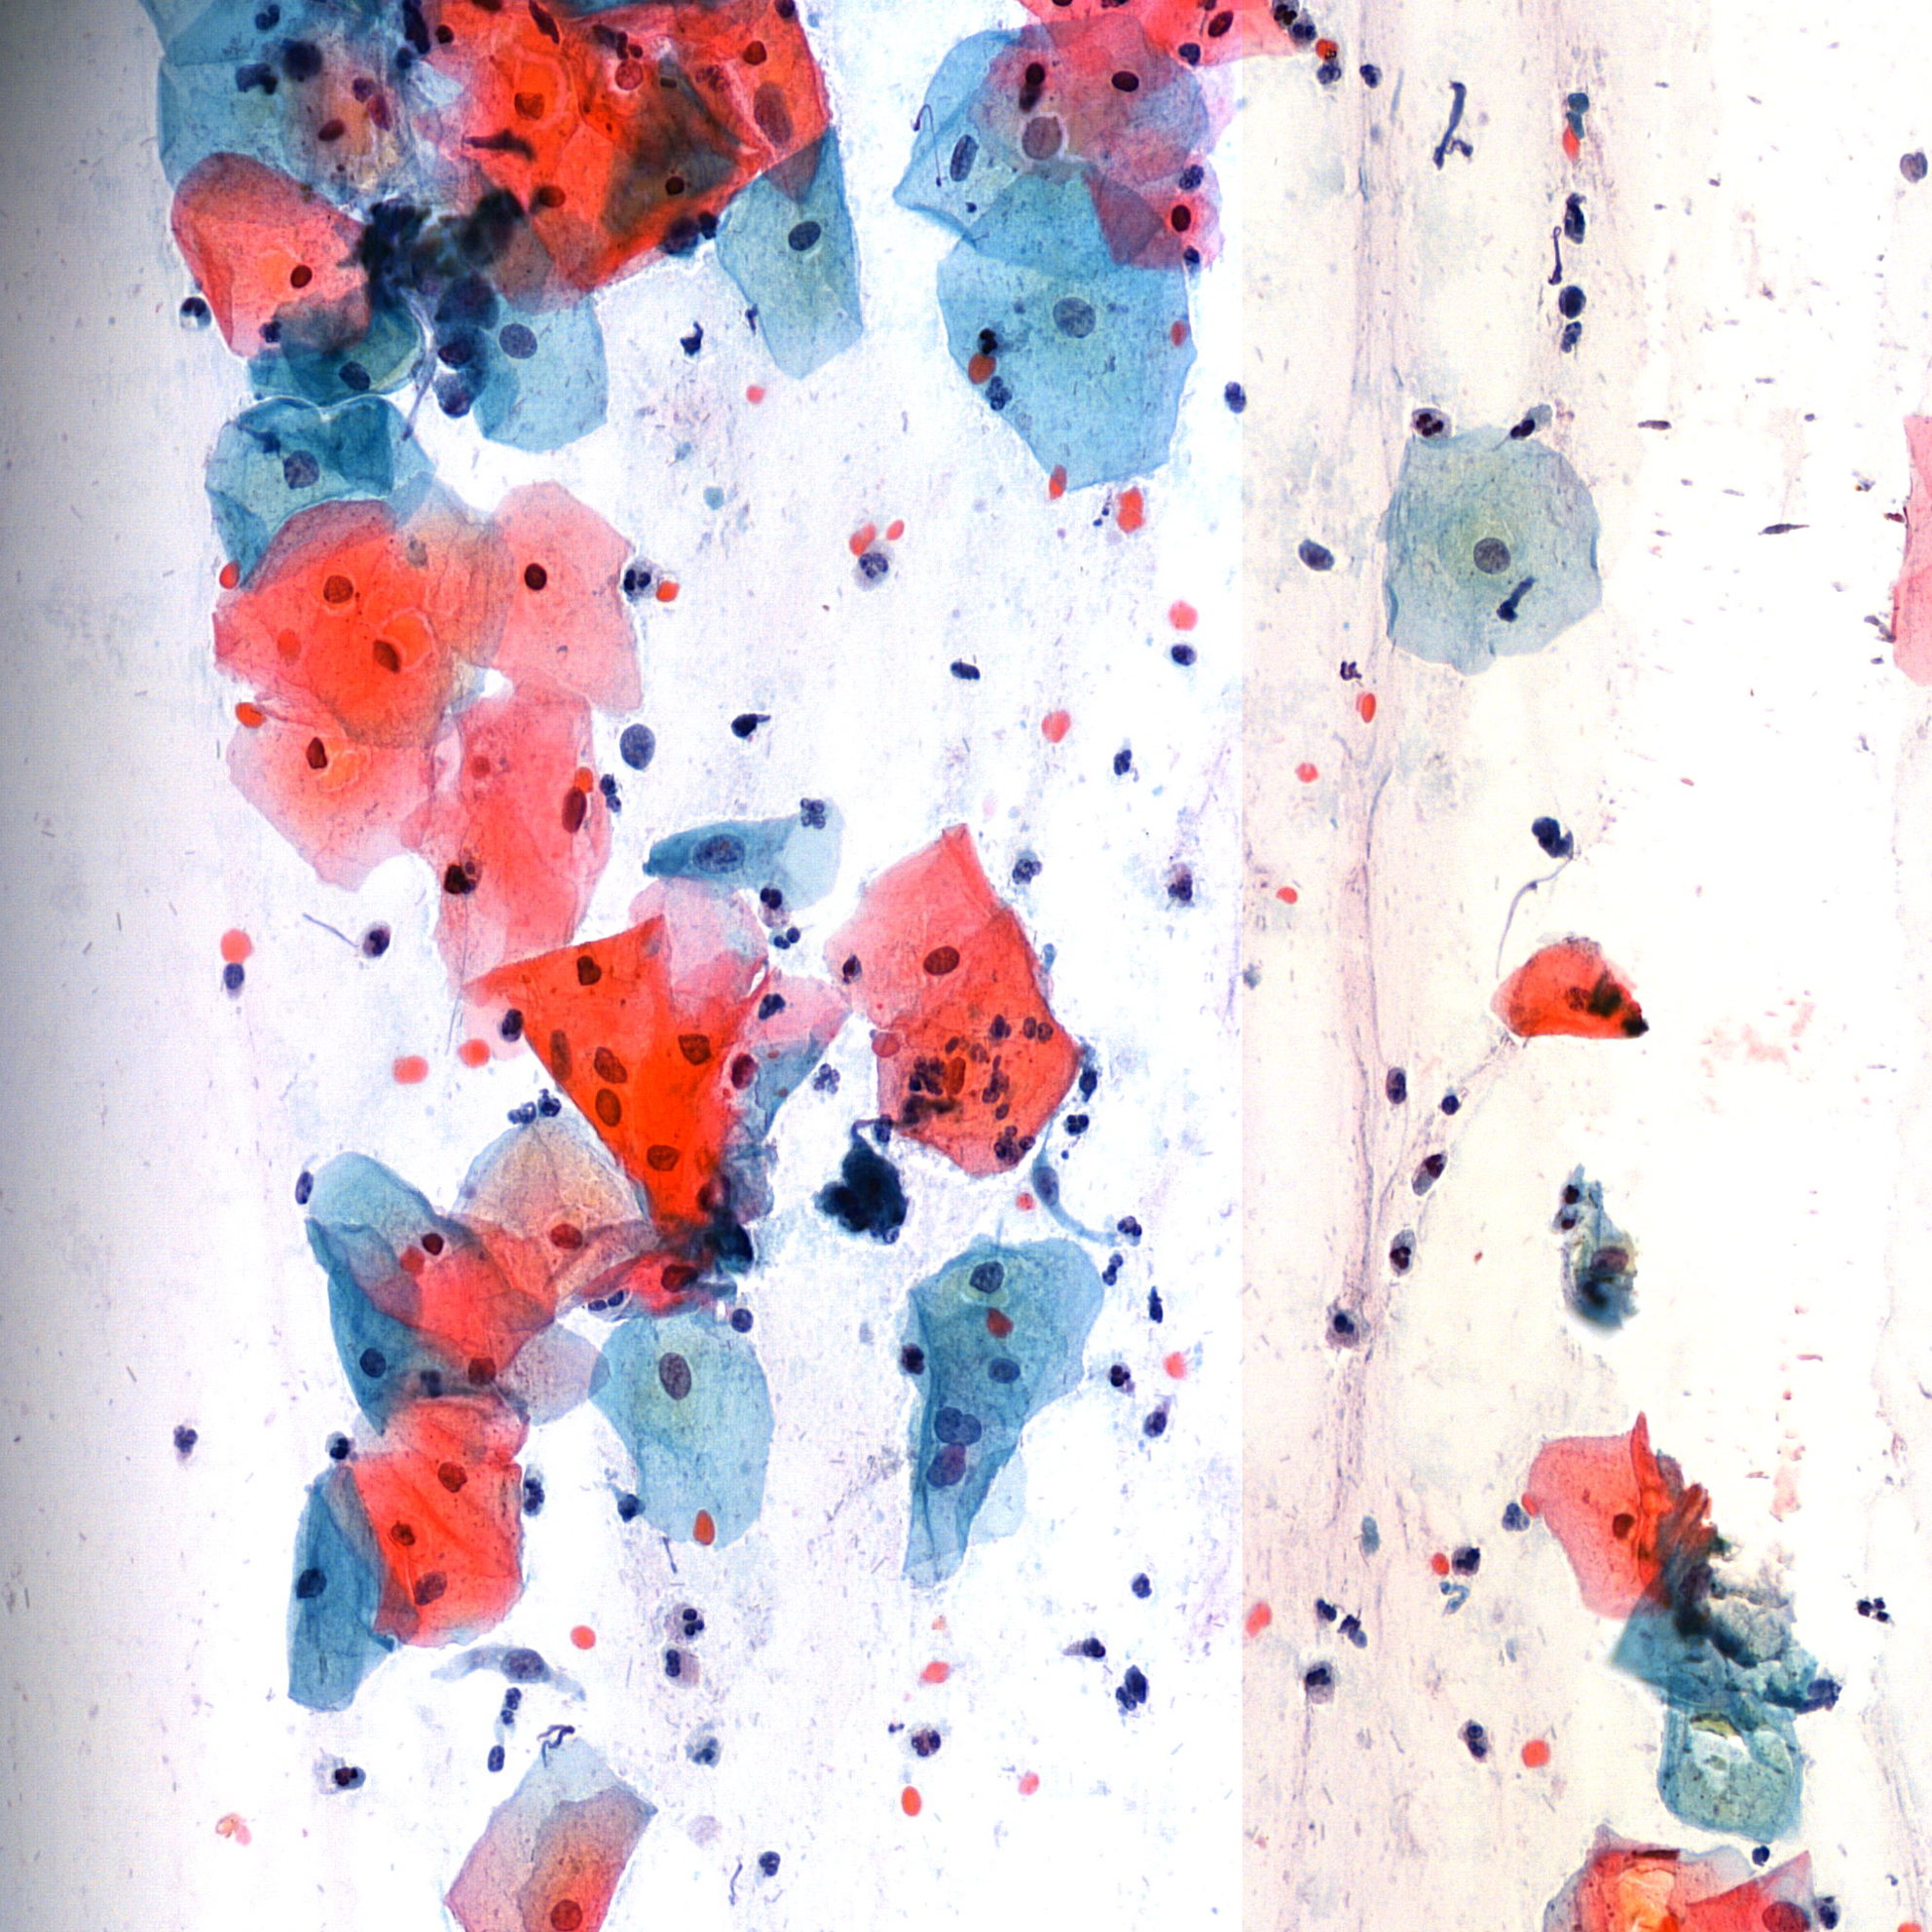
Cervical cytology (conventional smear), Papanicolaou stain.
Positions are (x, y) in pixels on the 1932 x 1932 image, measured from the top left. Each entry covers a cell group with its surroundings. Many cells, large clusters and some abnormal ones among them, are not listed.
1. Normal cells (NILM): (1059, 289)
2. Normal cells (NILM): (529, 333)
3. Normal cells (NILM): (1494, 547)
4. Normal cells (NILM): (525, 1321)
5. Abnormal cells (epithelial cell abnormality): (1002, 1407)
6. Normal cells (NILM): (352, 1586)
7. Normal cells (NILM): (550, 1814)